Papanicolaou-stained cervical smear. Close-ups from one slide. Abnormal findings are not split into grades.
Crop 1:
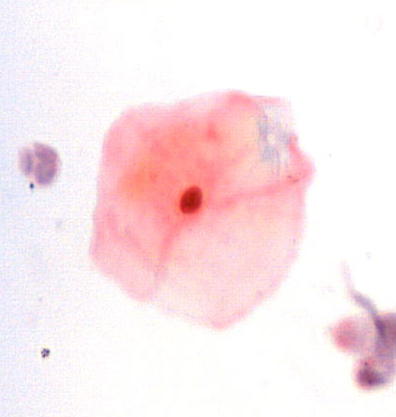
Screening result: no epithelial abnormality (NILM)
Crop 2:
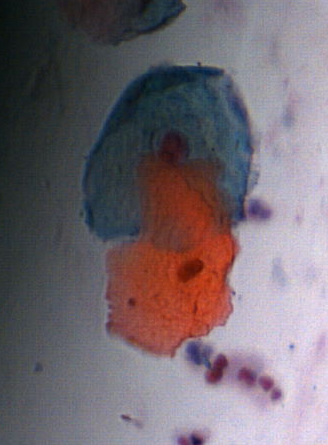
Screening result: no epithelial abnormality (NILM)
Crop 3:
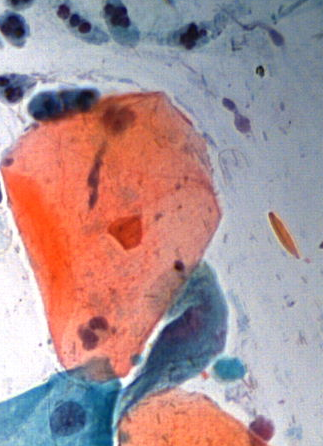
Screening result: no epithelial abnormality (NILM)
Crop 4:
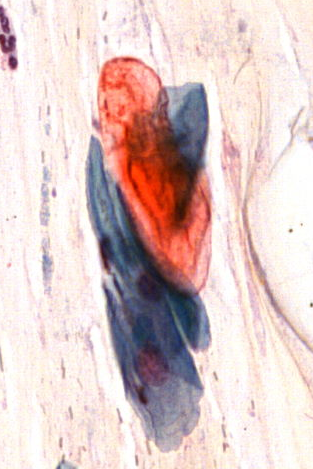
Screening result: no epithelial abnormality (NILM)